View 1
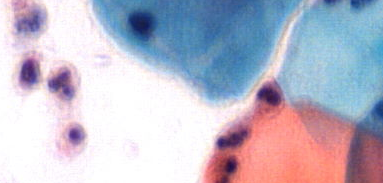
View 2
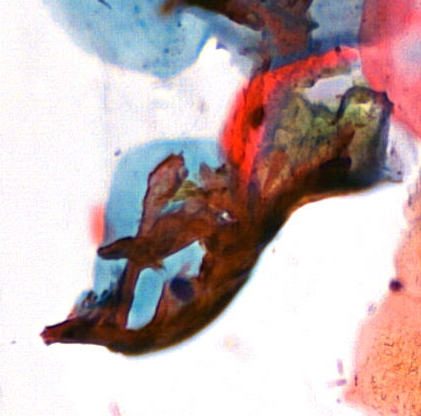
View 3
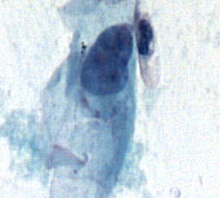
Papanicolaou-stained cervical smear.
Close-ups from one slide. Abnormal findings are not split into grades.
View 1: not interpretable
View 2: not interpretable
View 3: abnormal cells (epithelial cell abnormality)